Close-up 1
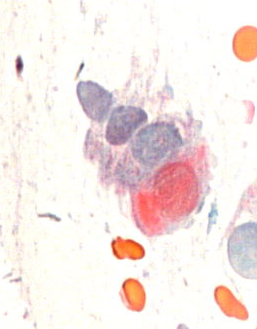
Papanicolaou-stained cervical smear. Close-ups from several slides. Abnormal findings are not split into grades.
Screening result: abnormal epithelial cells
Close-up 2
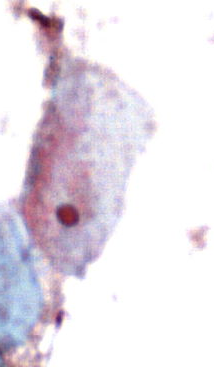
Screening result: normal cells (NILM)
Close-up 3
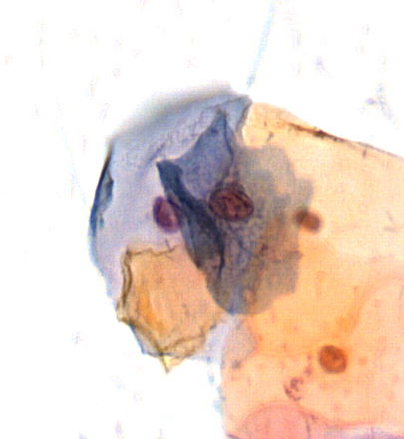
Screening result: normal cells (NILM)
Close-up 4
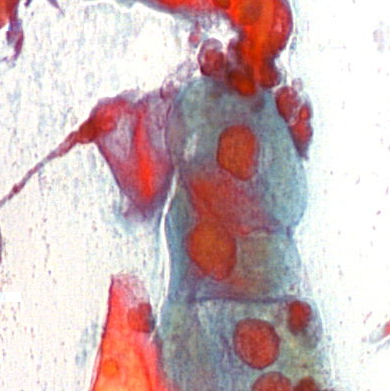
Screening result: abnormal epithelial cells